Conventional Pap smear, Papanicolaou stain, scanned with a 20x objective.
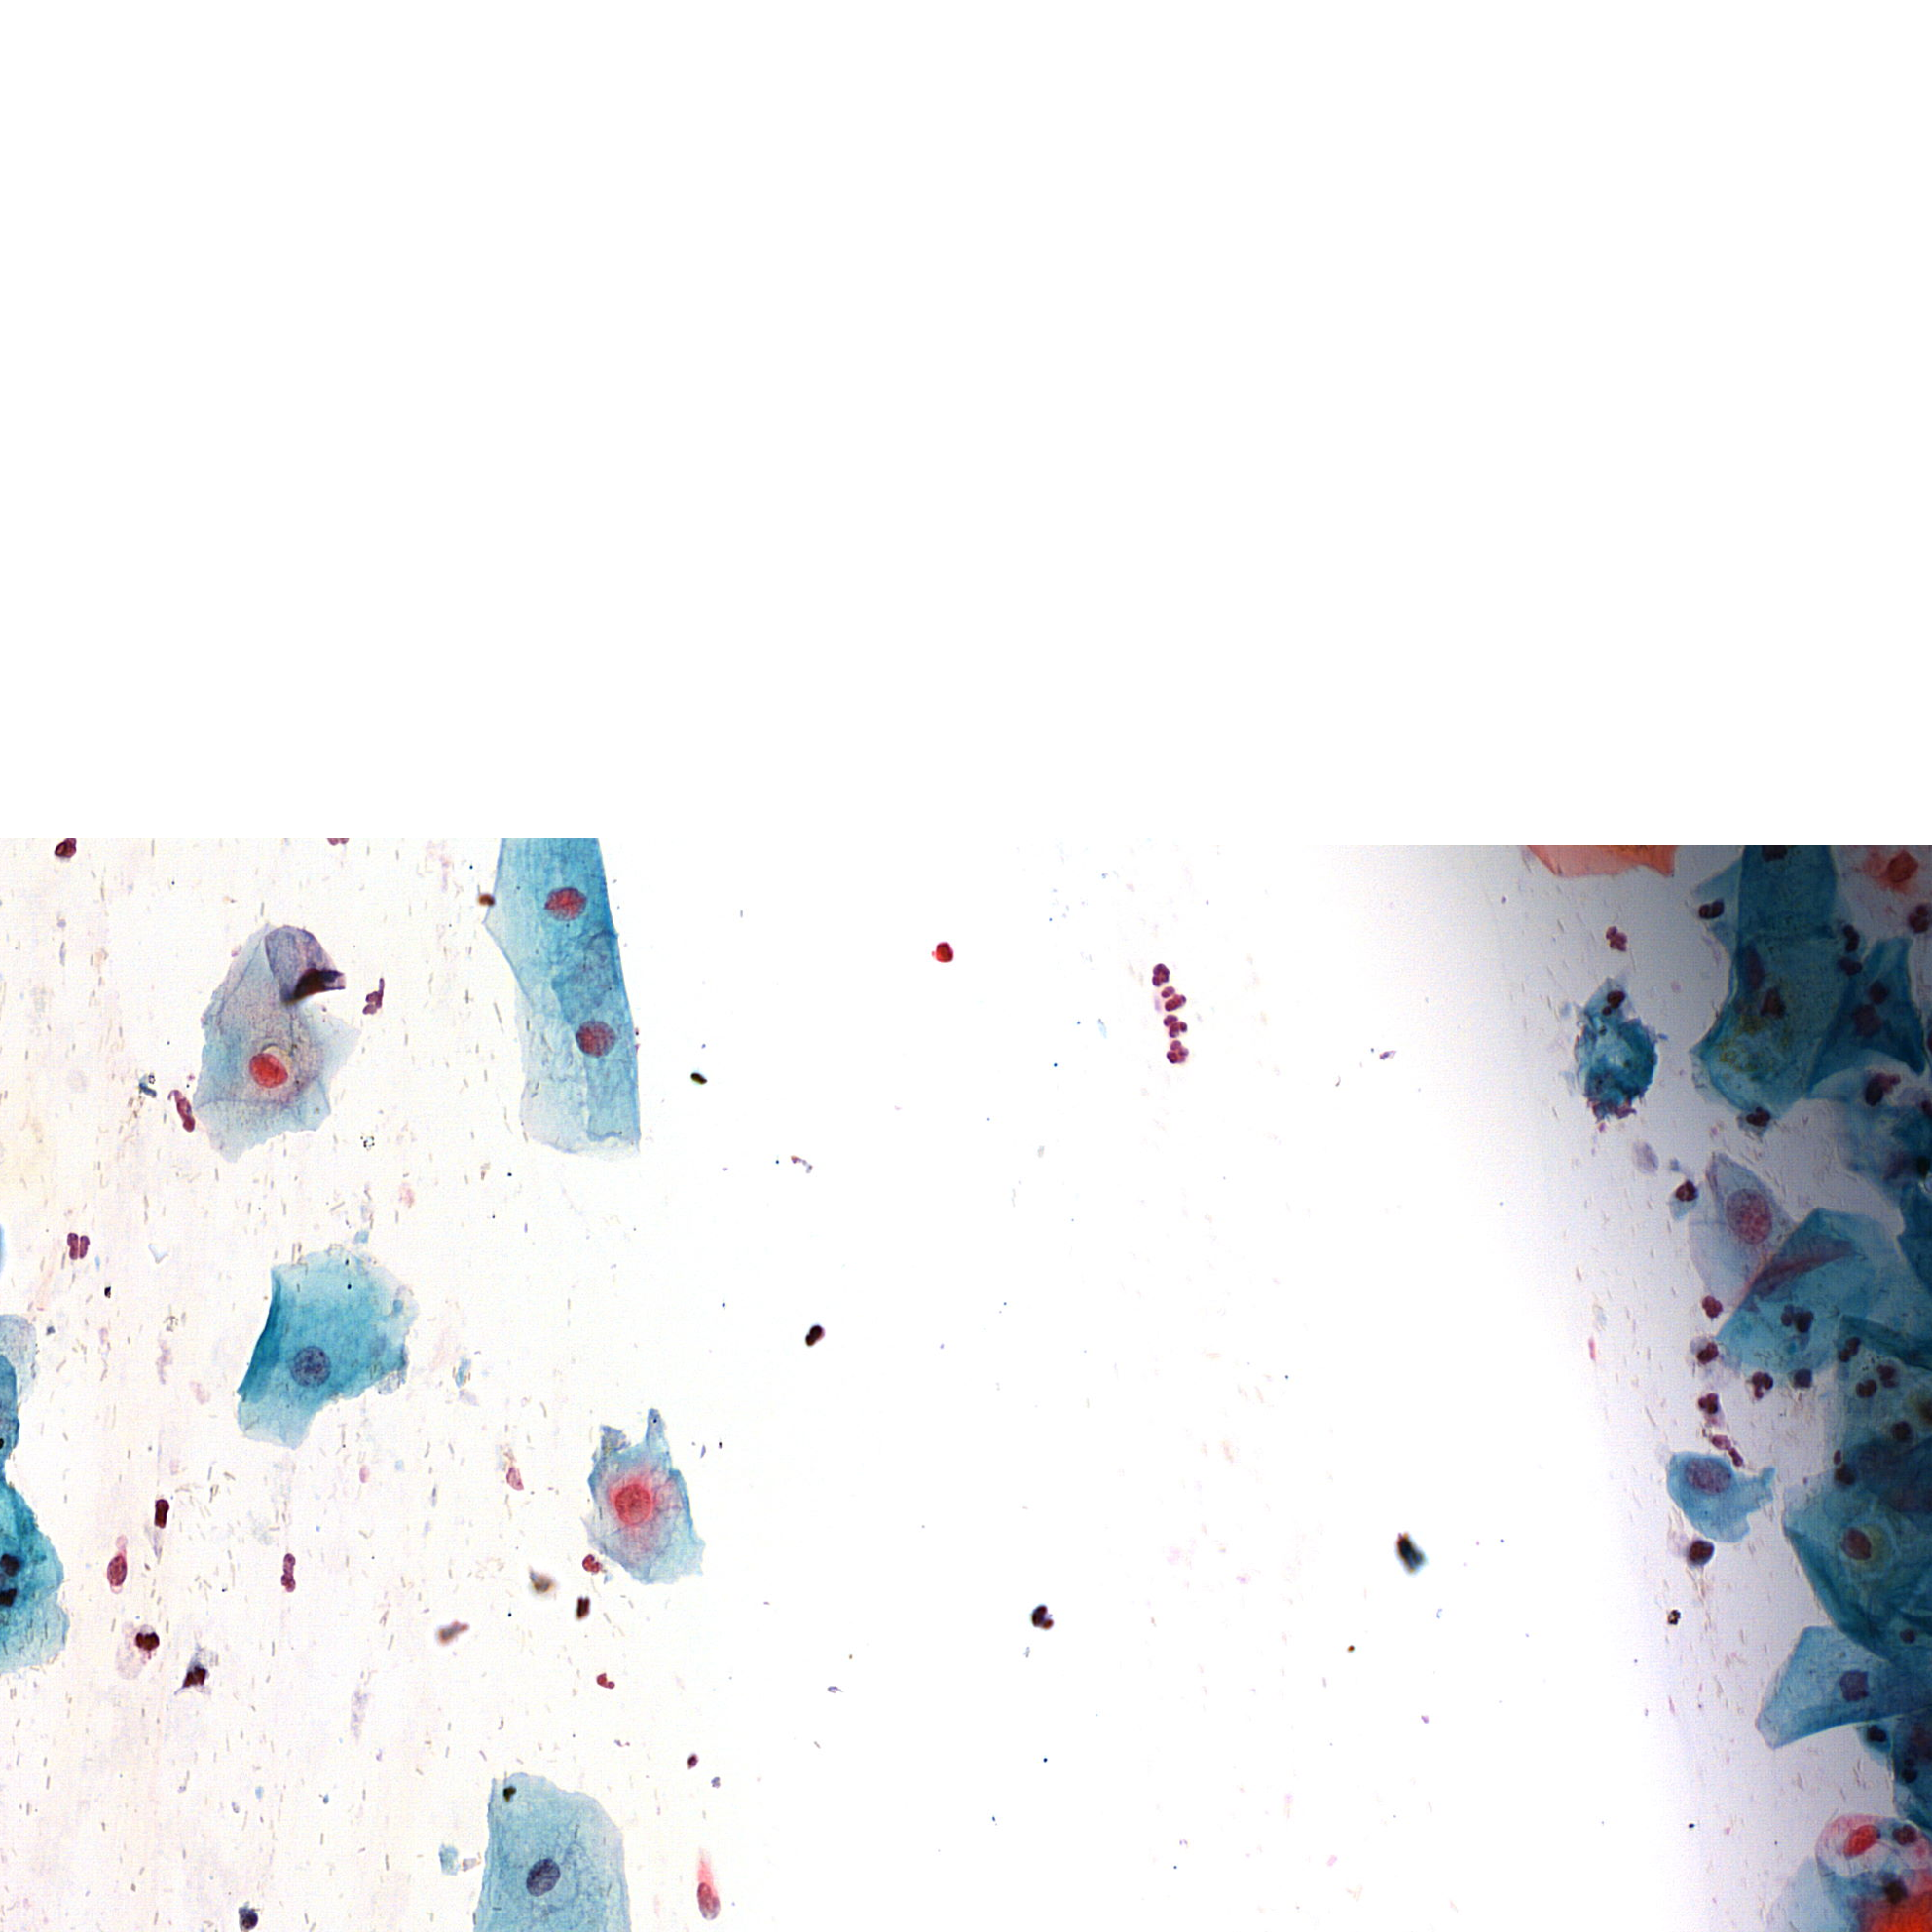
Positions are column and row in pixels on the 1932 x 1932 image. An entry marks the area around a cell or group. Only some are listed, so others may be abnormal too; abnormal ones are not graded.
Normal, NILM at column 318, row 1346
Normal, NILM at column 653, row 1508
Normal, NILM at column 550, row 1849